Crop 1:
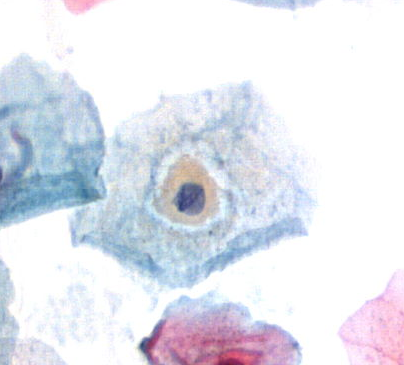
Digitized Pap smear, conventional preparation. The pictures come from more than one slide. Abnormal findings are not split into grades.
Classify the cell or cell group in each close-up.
Classified as negative for intraepithelial lesion or malignancy (NILM).
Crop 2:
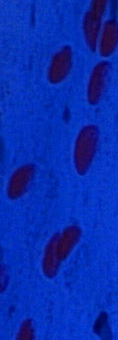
Not interpretable.
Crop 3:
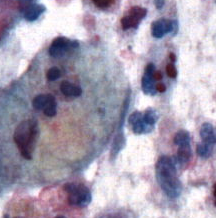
Read as abnormal epithelial cells.
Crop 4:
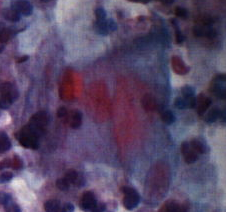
Read as abnormal epithelial cells.